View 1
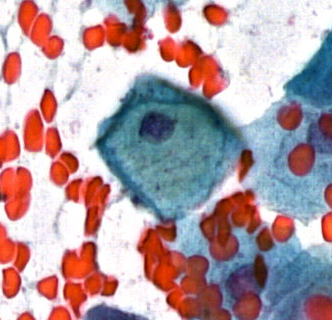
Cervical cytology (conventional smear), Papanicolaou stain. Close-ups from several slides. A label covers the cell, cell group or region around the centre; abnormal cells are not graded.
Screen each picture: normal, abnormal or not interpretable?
Normal cells (NILM).
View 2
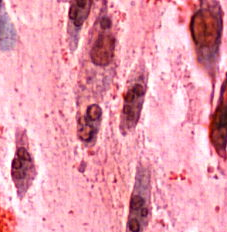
Seen here: not interpretable.
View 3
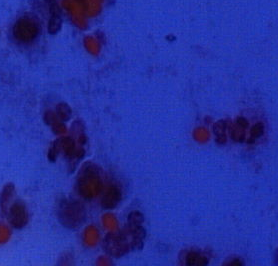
Classified as not interpretable.
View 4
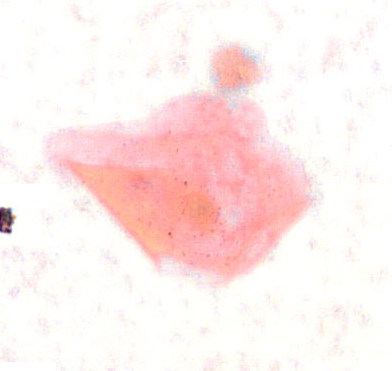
Interpretation: not interpretable.
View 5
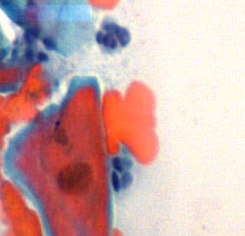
Interpretation: normal cells (NILM).
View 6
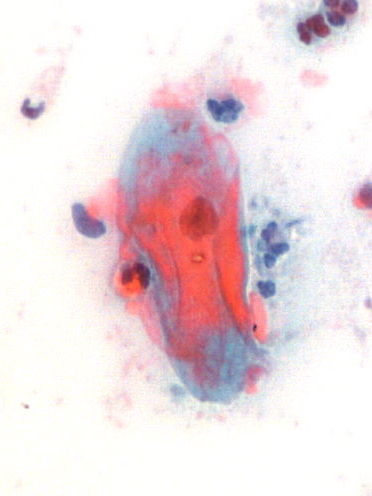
Seen here: normal cells (NILM).
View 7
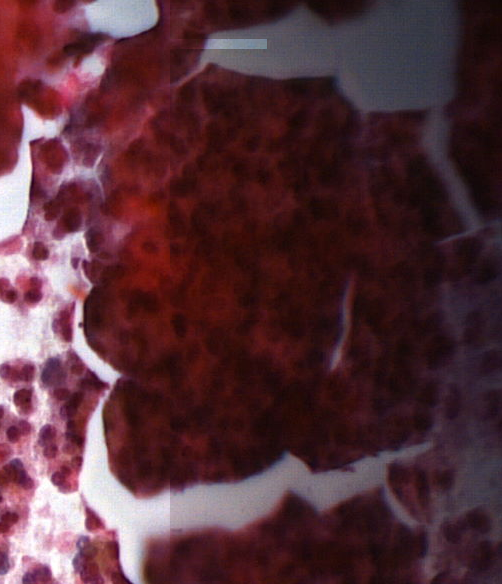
Seen here: not interpretable.
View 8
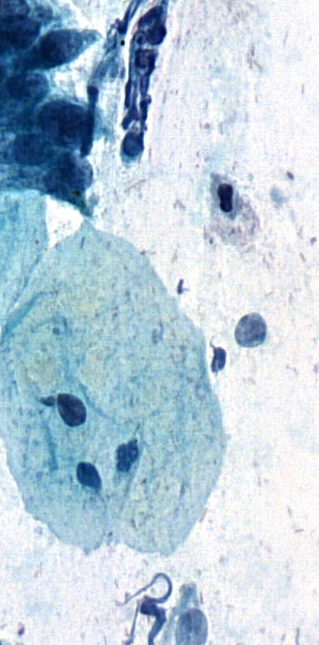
Classified as normal cells (NILM).